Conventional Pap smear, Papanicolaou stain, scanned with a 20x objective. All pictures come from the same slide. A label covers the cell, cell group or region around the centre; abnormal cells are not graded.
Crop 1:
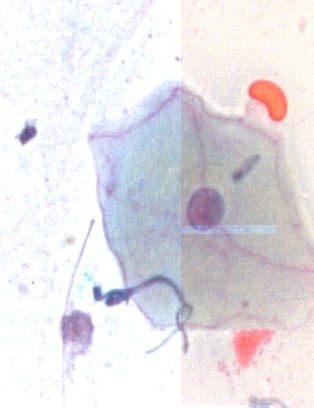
Classified as normal cells (NILM).
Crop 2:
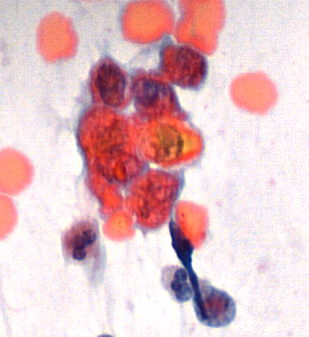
Seen here: abnormal epithelial cells.